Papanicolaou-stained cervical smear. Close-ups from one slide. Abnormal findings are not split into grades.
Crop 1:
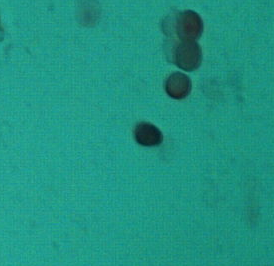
Read as not suitable for evaluation.
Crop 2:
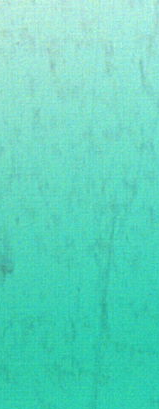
Read as not suitable for evaluation.
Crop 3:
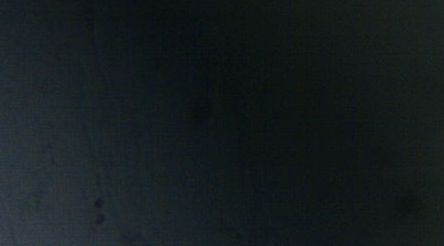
Not suitable for evaluation.
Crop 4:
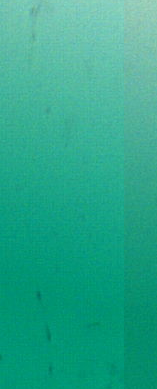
Interpretation: not suitable for evaluation.
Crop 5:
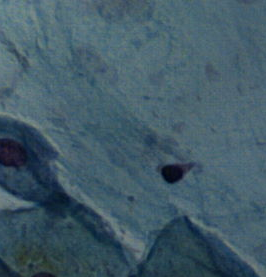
Not suitable for evaluation.
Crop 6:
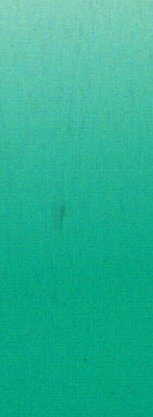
Seen here: not suitable for evaluation.